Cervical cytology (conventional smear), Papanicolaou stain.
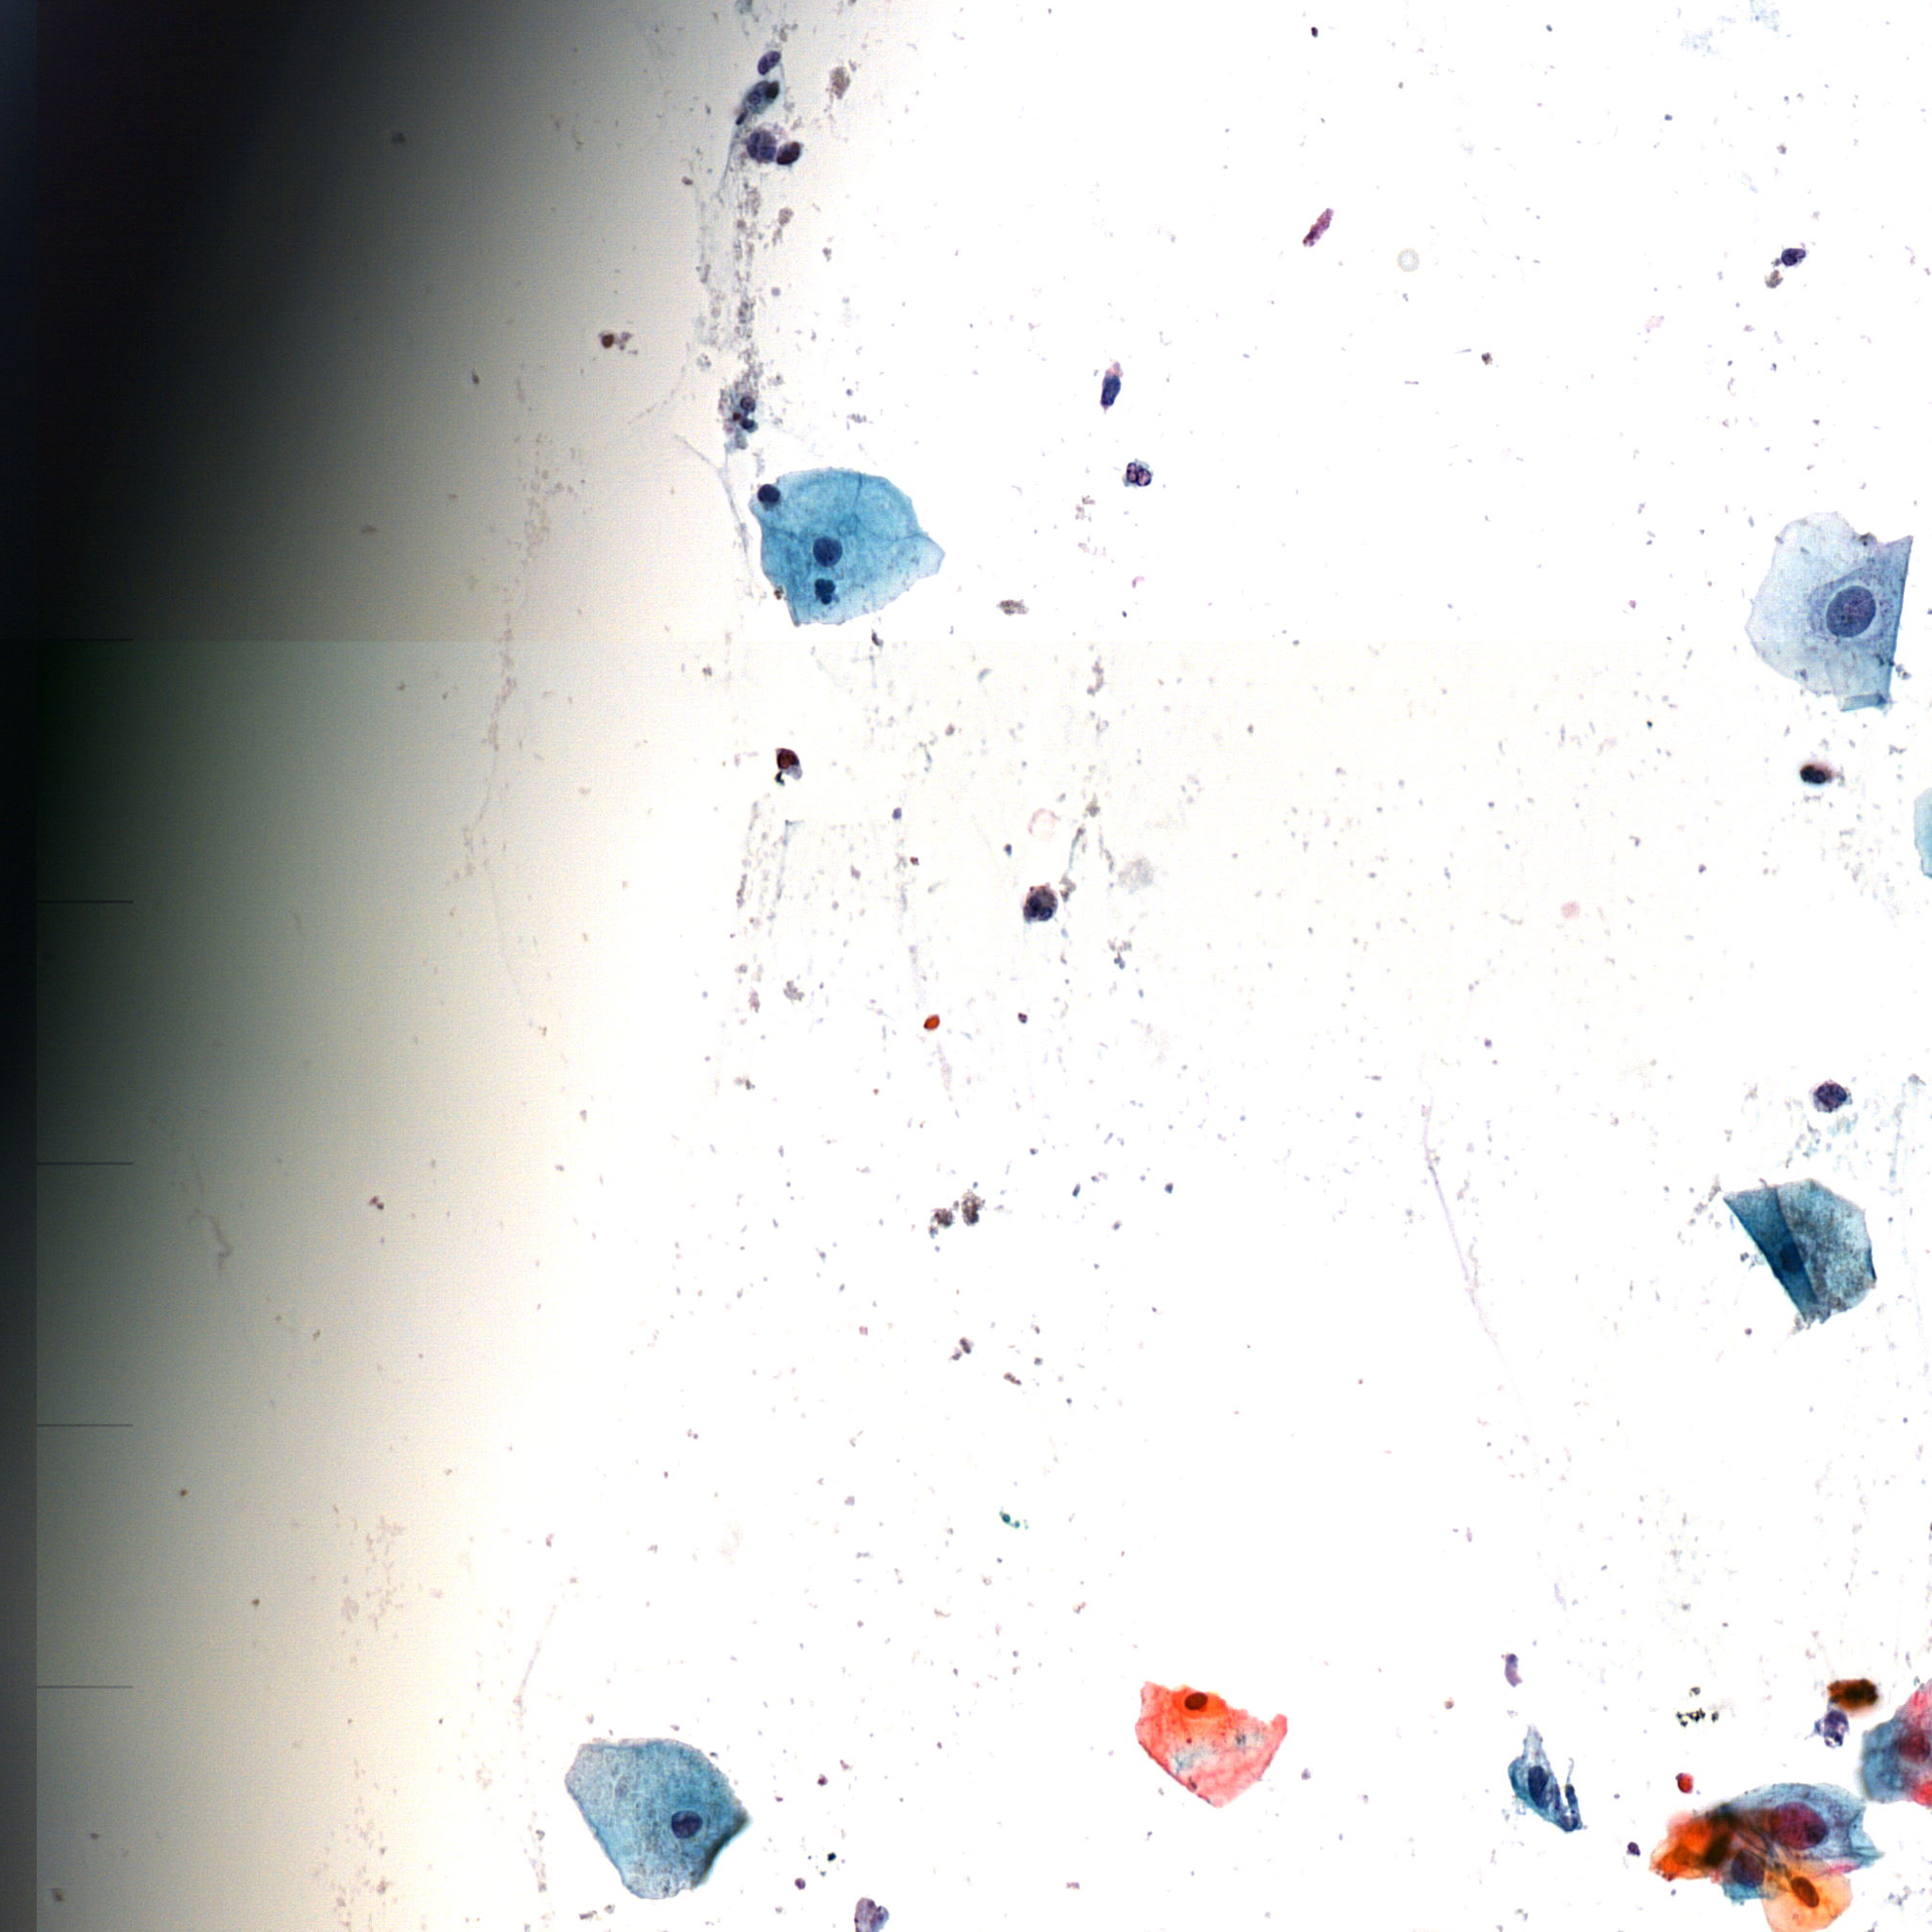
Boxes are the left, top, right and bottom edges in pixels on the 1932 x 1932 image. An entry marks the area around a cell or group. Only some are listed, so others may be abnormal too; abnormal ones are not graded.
- left=1666, top=430, right=1931, bottom=799: abnormal cells (epithelial cell abnormality)
- left=1642, top=1091, right=1932, bottom=1403: normal, NILM
- left=475, top=1644, right=820, bottom=1932: normal, NILM
- left=1558, top=1694, right=1932, bottom=1932: abnormal cells (epithelial cell abnormality)